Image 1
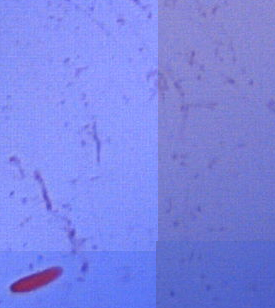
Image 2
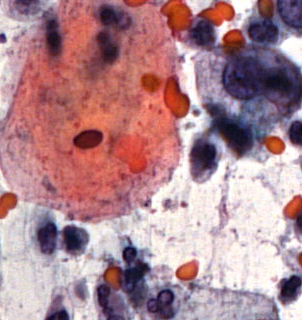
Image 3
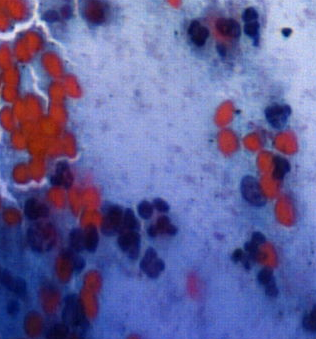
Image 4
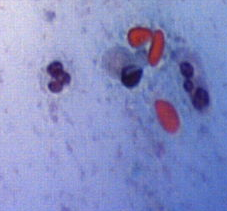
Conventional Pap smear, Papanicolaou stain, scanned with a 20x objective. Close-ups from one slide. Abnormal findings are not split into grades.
Image 1: not interpretable
Image 2: normal, NILM
Image 3: not interpretable
Image 4: not interpretable